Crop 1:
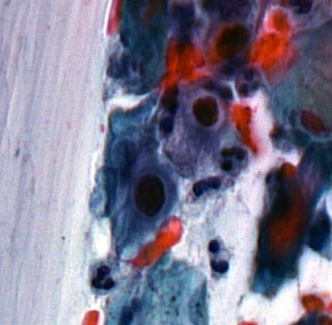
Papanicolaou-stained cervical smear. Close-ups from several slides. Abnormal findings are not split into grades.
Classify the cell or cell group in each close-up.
Seen here: epithelial cell abnormality.
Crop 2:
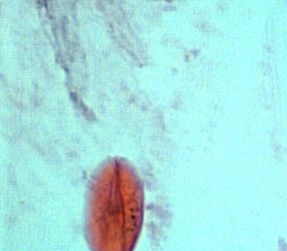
Interpretation: normal cells (NILM).
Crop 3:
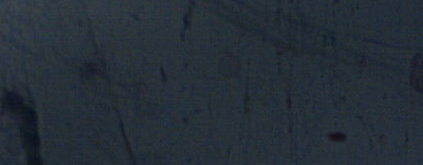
Classified as not interpretable.
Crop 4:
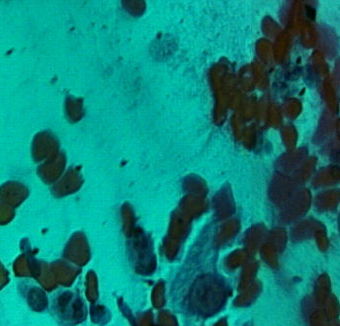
Not interpretable.
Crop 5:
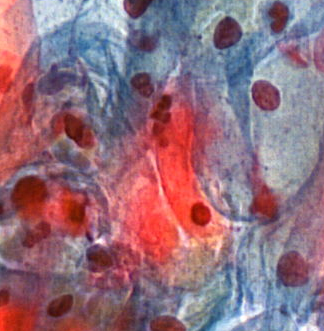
Normal cells (NILM).